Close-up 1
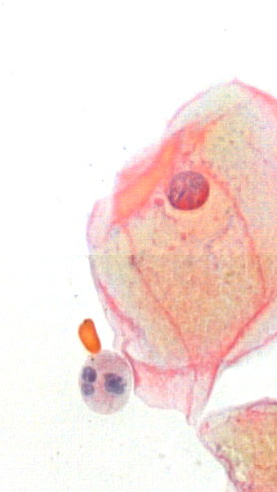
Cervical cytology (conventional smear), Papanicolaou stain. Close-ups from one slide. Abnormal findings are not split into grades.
Classified as normal, NILM.
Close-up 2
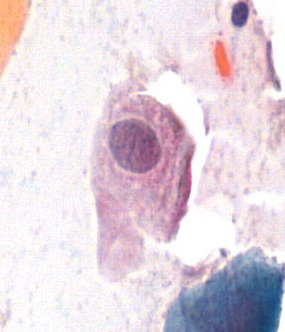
Classified as abnormal epithelial cells.